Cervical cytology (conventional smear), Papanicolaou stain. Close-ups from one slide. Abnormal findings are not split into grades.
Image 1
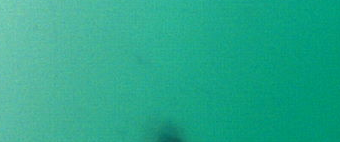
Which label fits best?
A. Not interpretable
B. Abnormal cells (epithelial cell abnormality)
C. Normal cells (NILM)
A. Not interpretable
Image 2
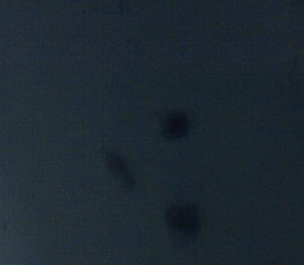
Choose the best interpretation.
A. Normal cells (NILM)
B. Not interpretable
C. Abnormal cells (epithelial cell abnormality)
B. Not interpretable